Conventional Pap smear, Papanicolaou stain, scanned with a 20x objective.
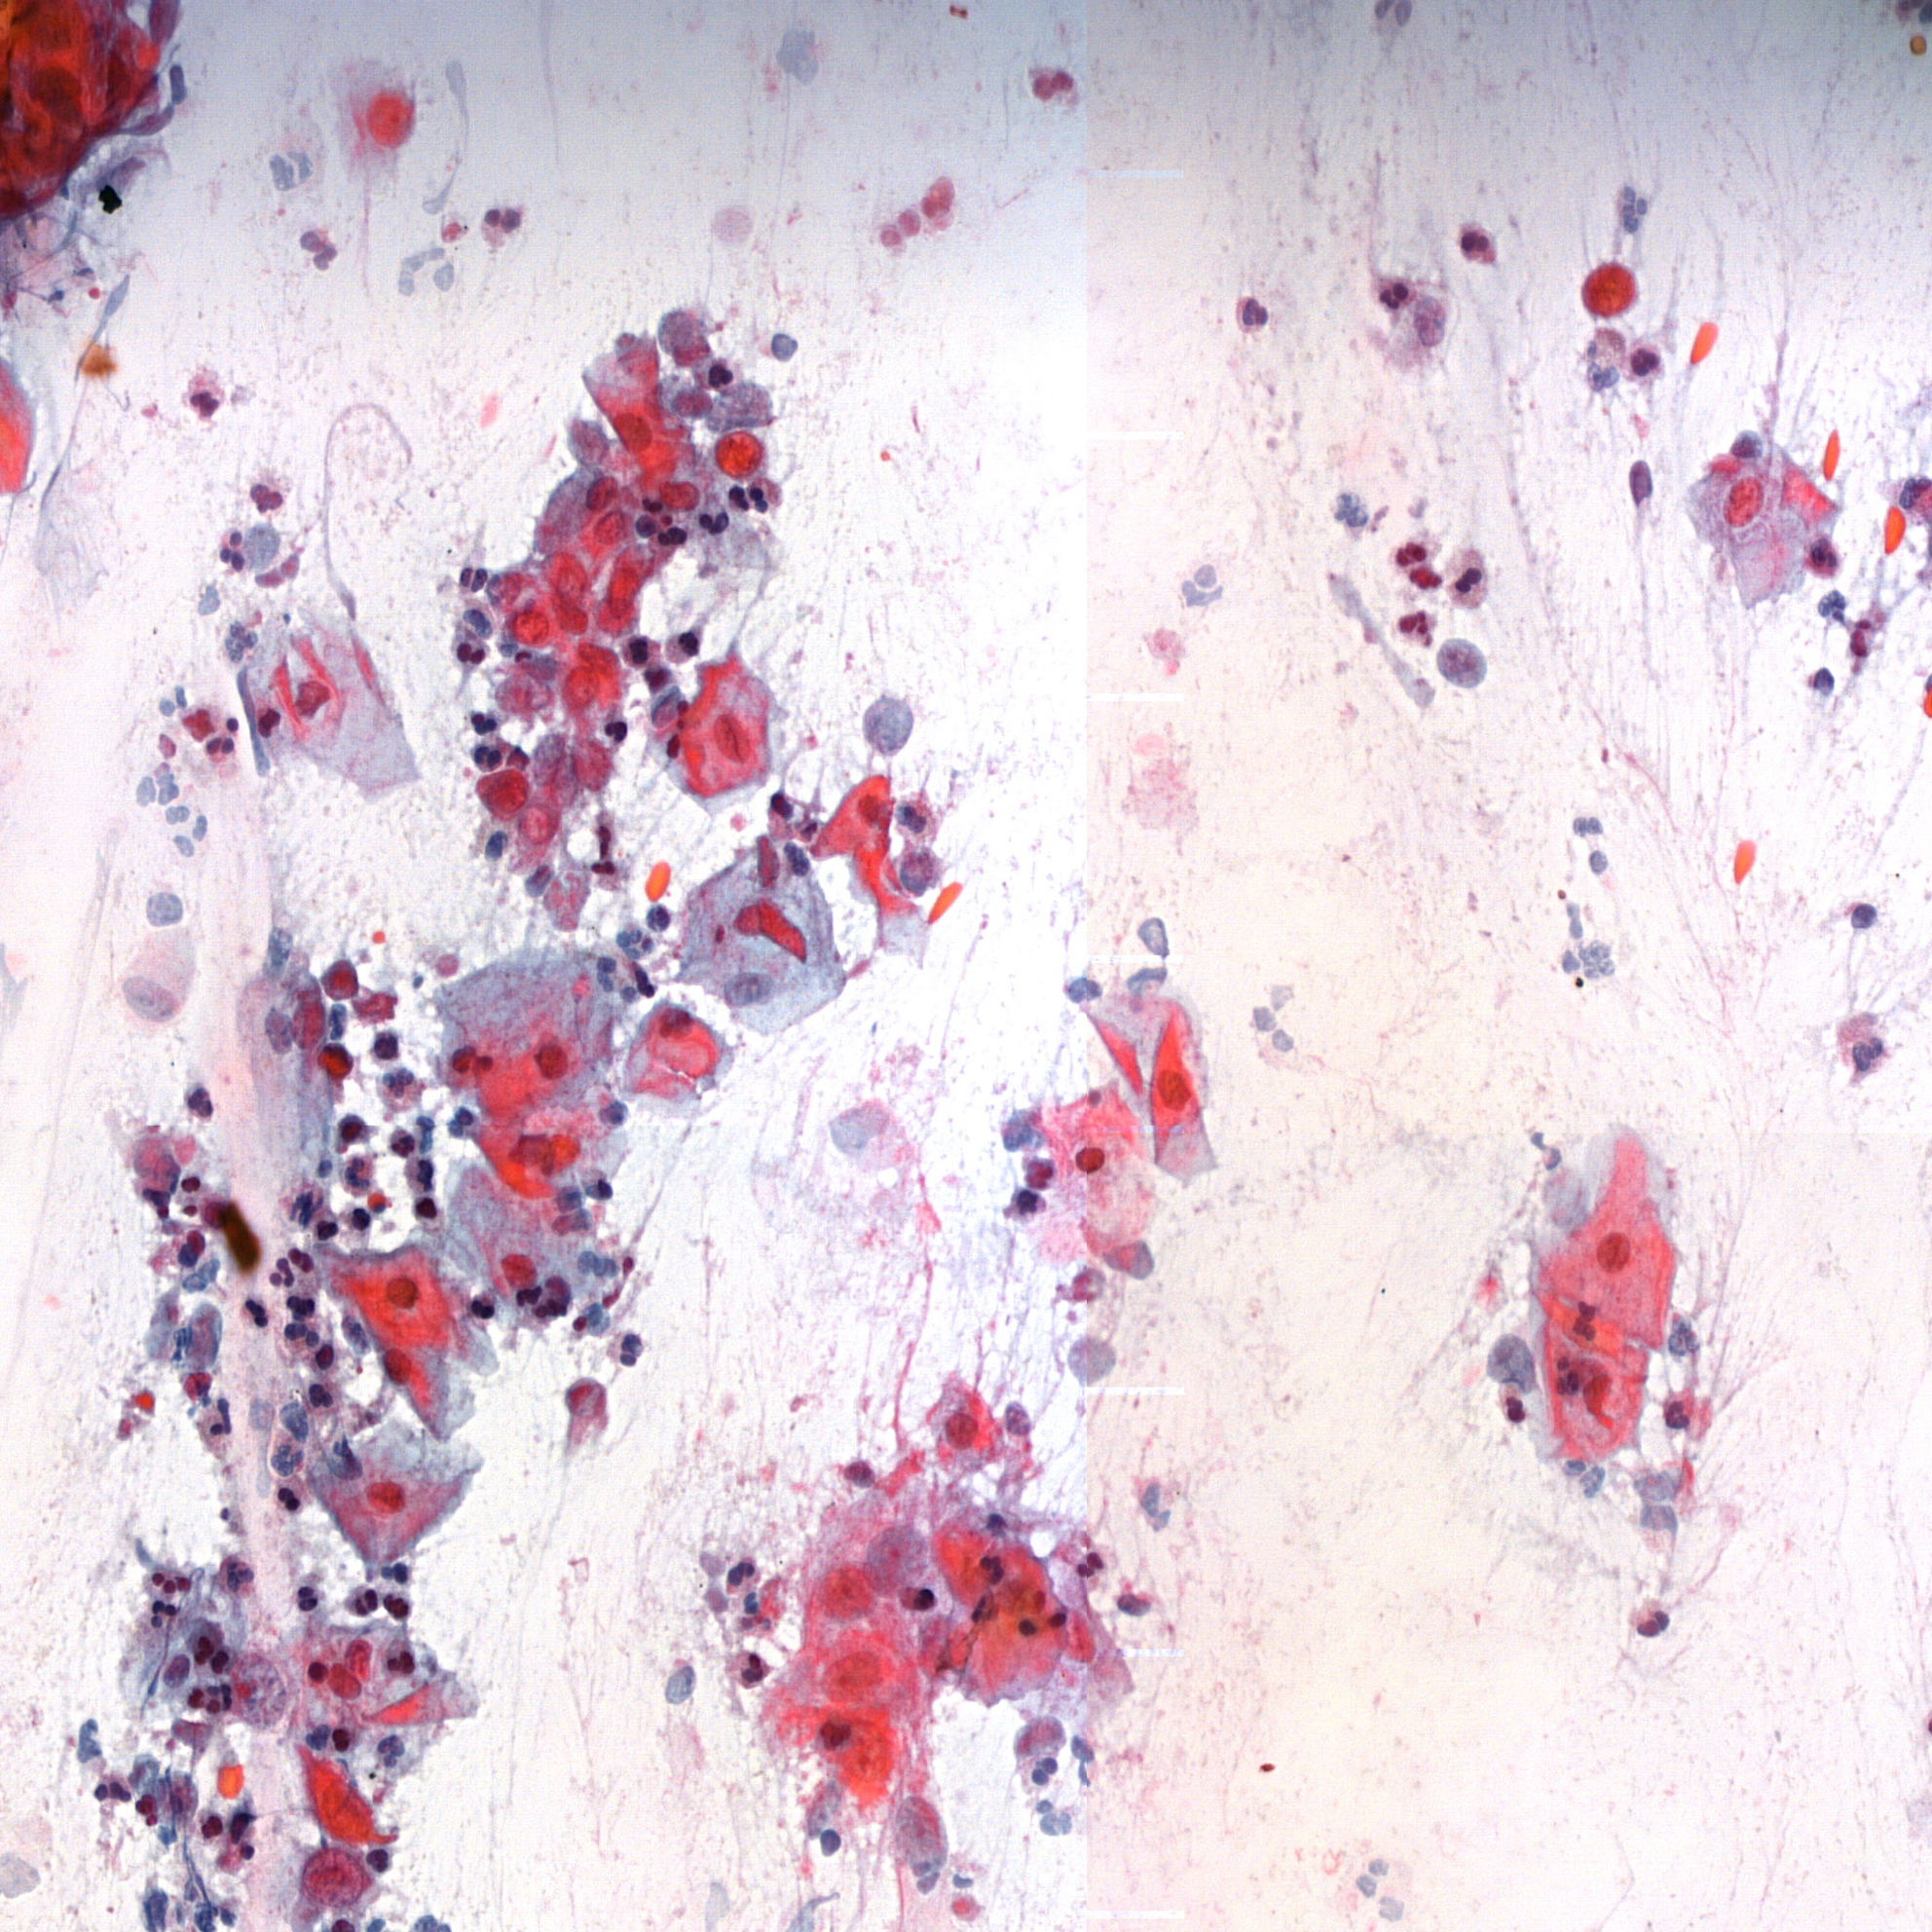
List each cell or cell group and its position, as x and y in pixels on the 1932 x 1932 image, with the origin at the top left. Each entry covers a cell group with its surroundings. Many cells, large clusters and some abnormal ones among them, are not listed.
Abnormal cells (epithelial cell abnormality): x=87, y=120; x=316, y=699; x=708, y=726; x=998, y=1595; x=865, y=1704
Normal cells (NILM): x=409, y=1324; x=1601, y=1329
Unsuitable for assessment: x=17, y=427; x=335, y=1900